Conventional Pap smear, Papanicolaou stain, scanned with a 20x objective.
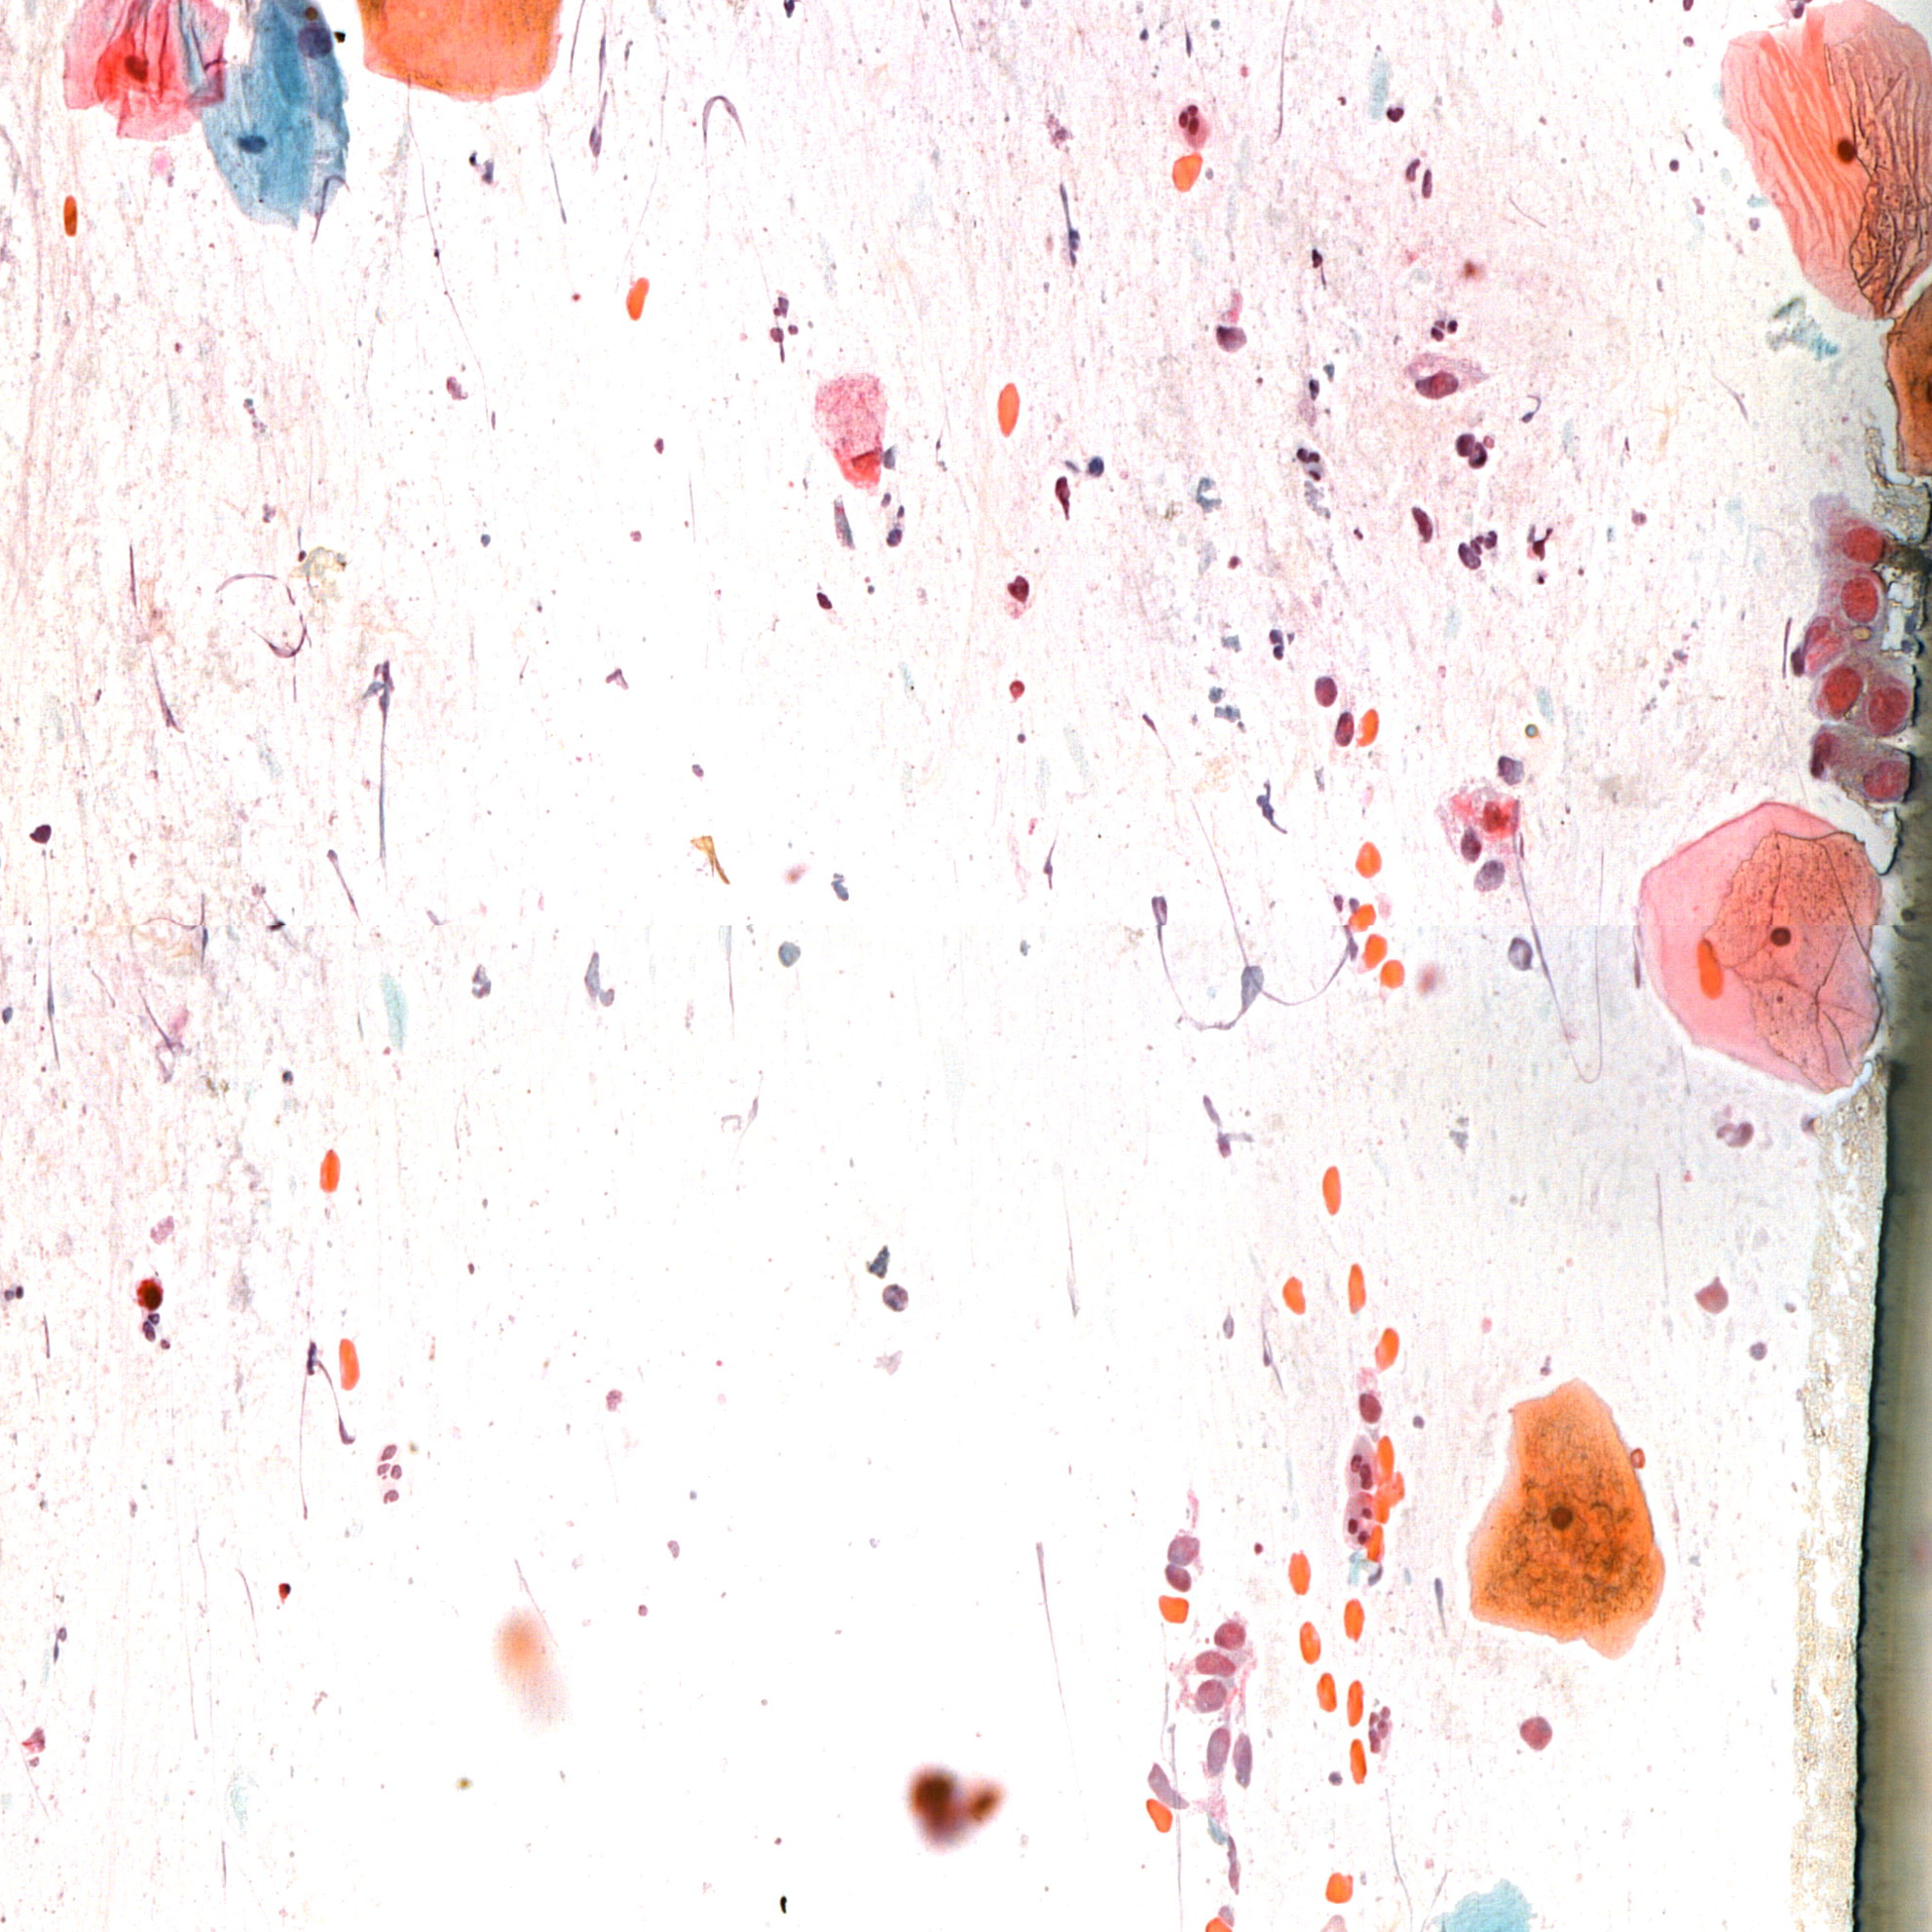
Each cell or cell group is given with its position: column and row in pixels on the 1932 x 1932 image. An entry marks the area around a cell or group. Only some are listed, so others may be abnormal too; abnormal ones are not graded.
1. Normal cells (NILM): column 151, row 65
2. Not interpretable: column 285, row 137
3. Normal cells (NILM): column 1797, row 267
4. Abnormal cells (epithelial cell abnormality): column 1867, row 687
5. Normal cells (NILM): column 1741, row 947
6. Normal cells (NILM): column 1571, row 1522